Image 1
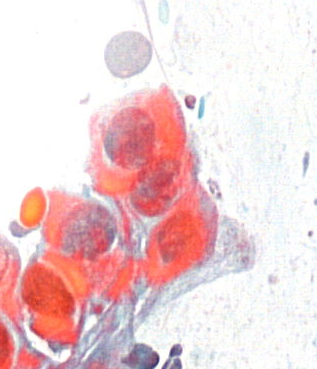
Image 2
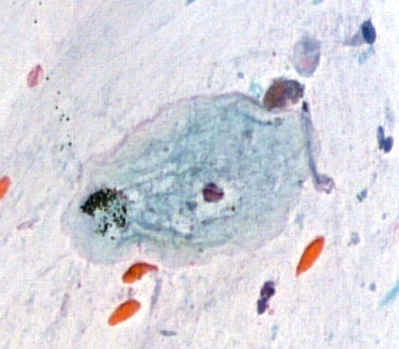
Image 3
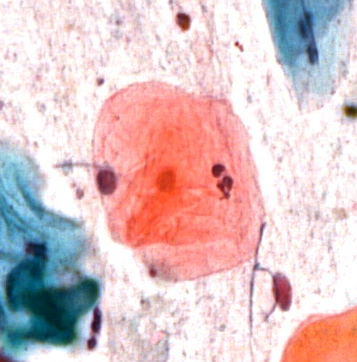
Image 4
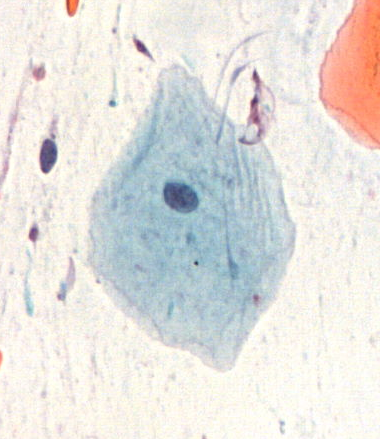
Cervical cytology (conventional smear), Papanicolaou stain.
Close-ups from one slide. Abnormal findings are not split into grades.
Image 1: abnormal cells (epithelial cell abnormality)
Image 2: negative for intraepithelial lesion or malignancy (NILM)
Image 3: negative for intraepithelial lesion or malignancy (NILM)
Image 4: negative for intraepithelial lesion or malignancy (NILM)